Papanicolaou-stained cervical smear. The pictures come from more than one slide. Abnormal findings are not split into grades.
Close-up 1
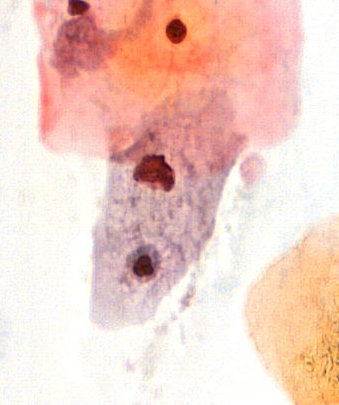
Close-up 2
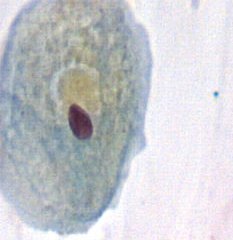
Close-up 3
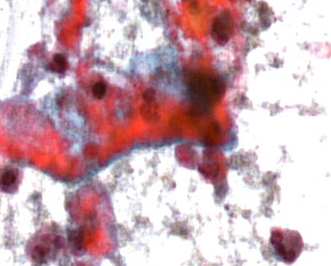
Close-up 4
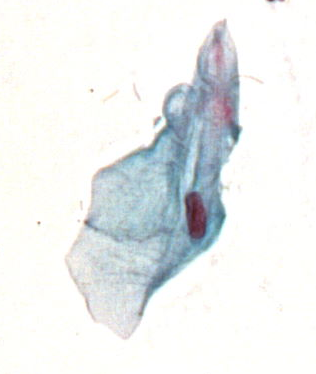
Close-up 1: normal cells (NILM)
Close-up 2: normal cells (NILM)
Close-up 3: not suitable for evaluation
Close-up 4: normal cells (NILM)